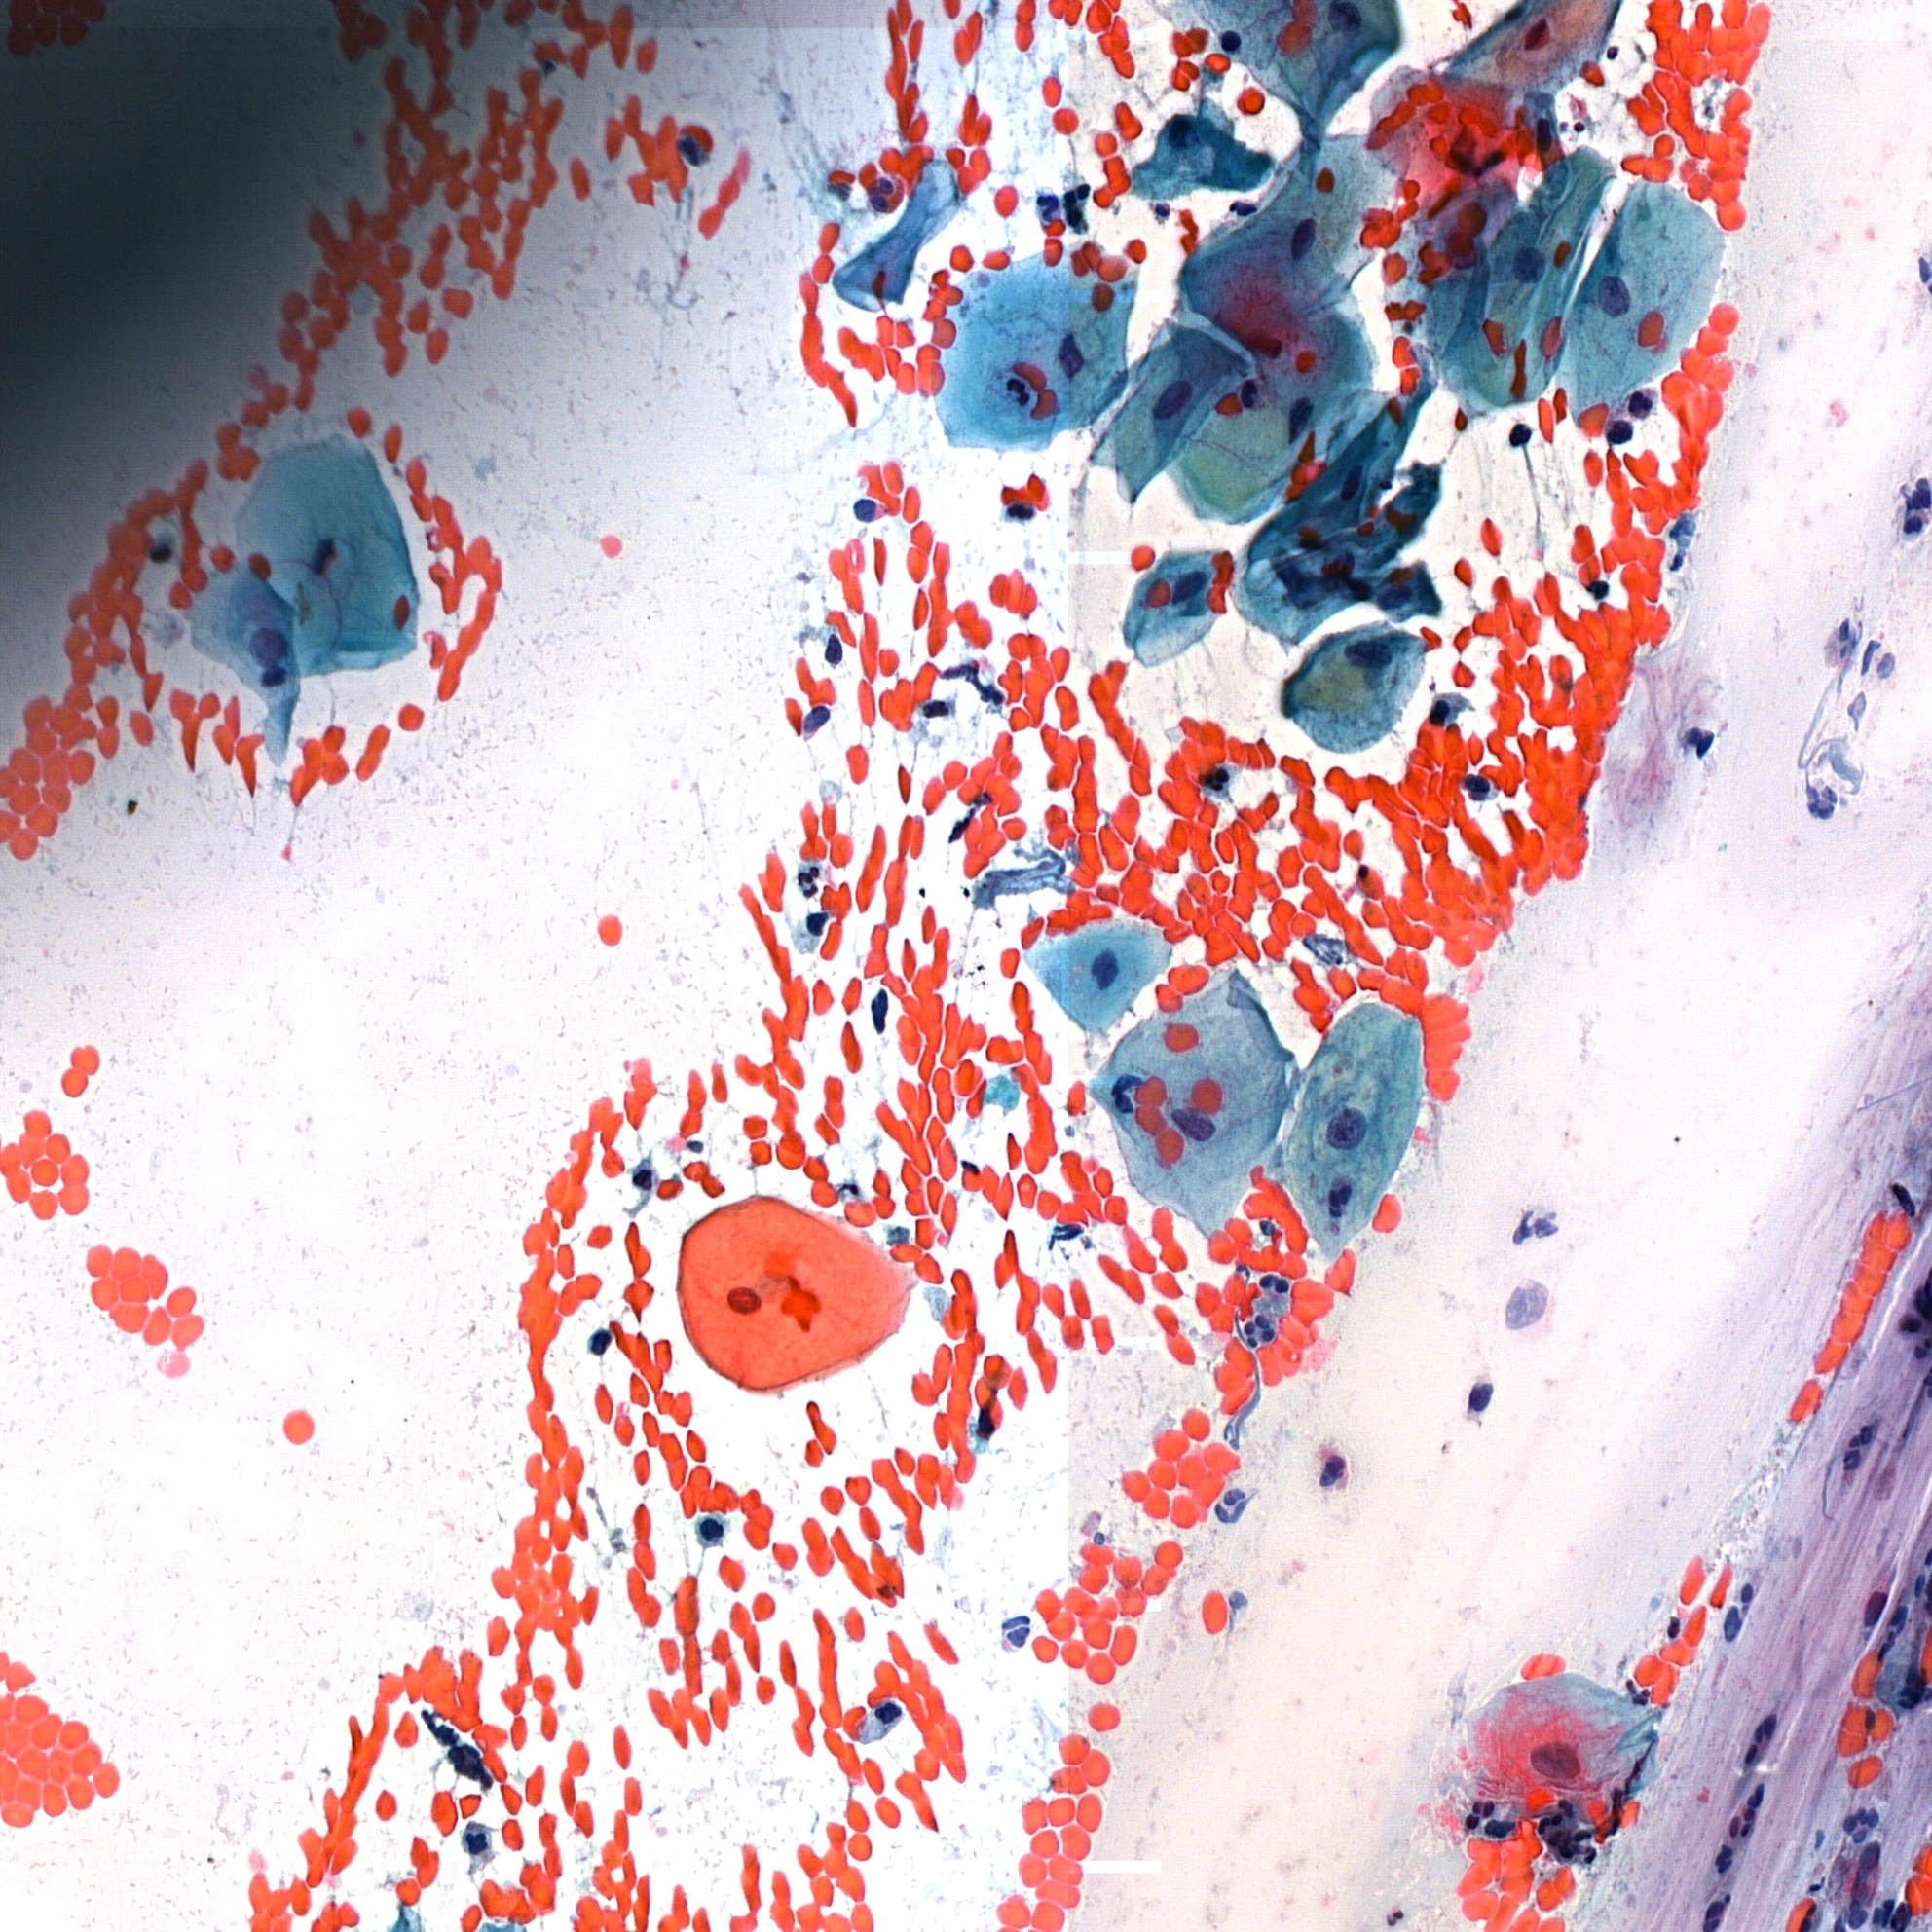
Papanicolaou-stained cervical smear.
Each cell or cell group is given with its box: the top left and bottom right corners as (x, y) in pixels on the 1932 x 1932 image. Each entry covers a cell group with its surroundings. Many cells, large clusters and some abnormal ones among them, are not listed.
1. Abnormal epithelial cells: (1047, 23), (1341, 292)
2. Abnormal epithelial cells: (1195, 534), (1511, 837)
3. Abnormal epithelial cells: (1078, 724), (1405, 1058)